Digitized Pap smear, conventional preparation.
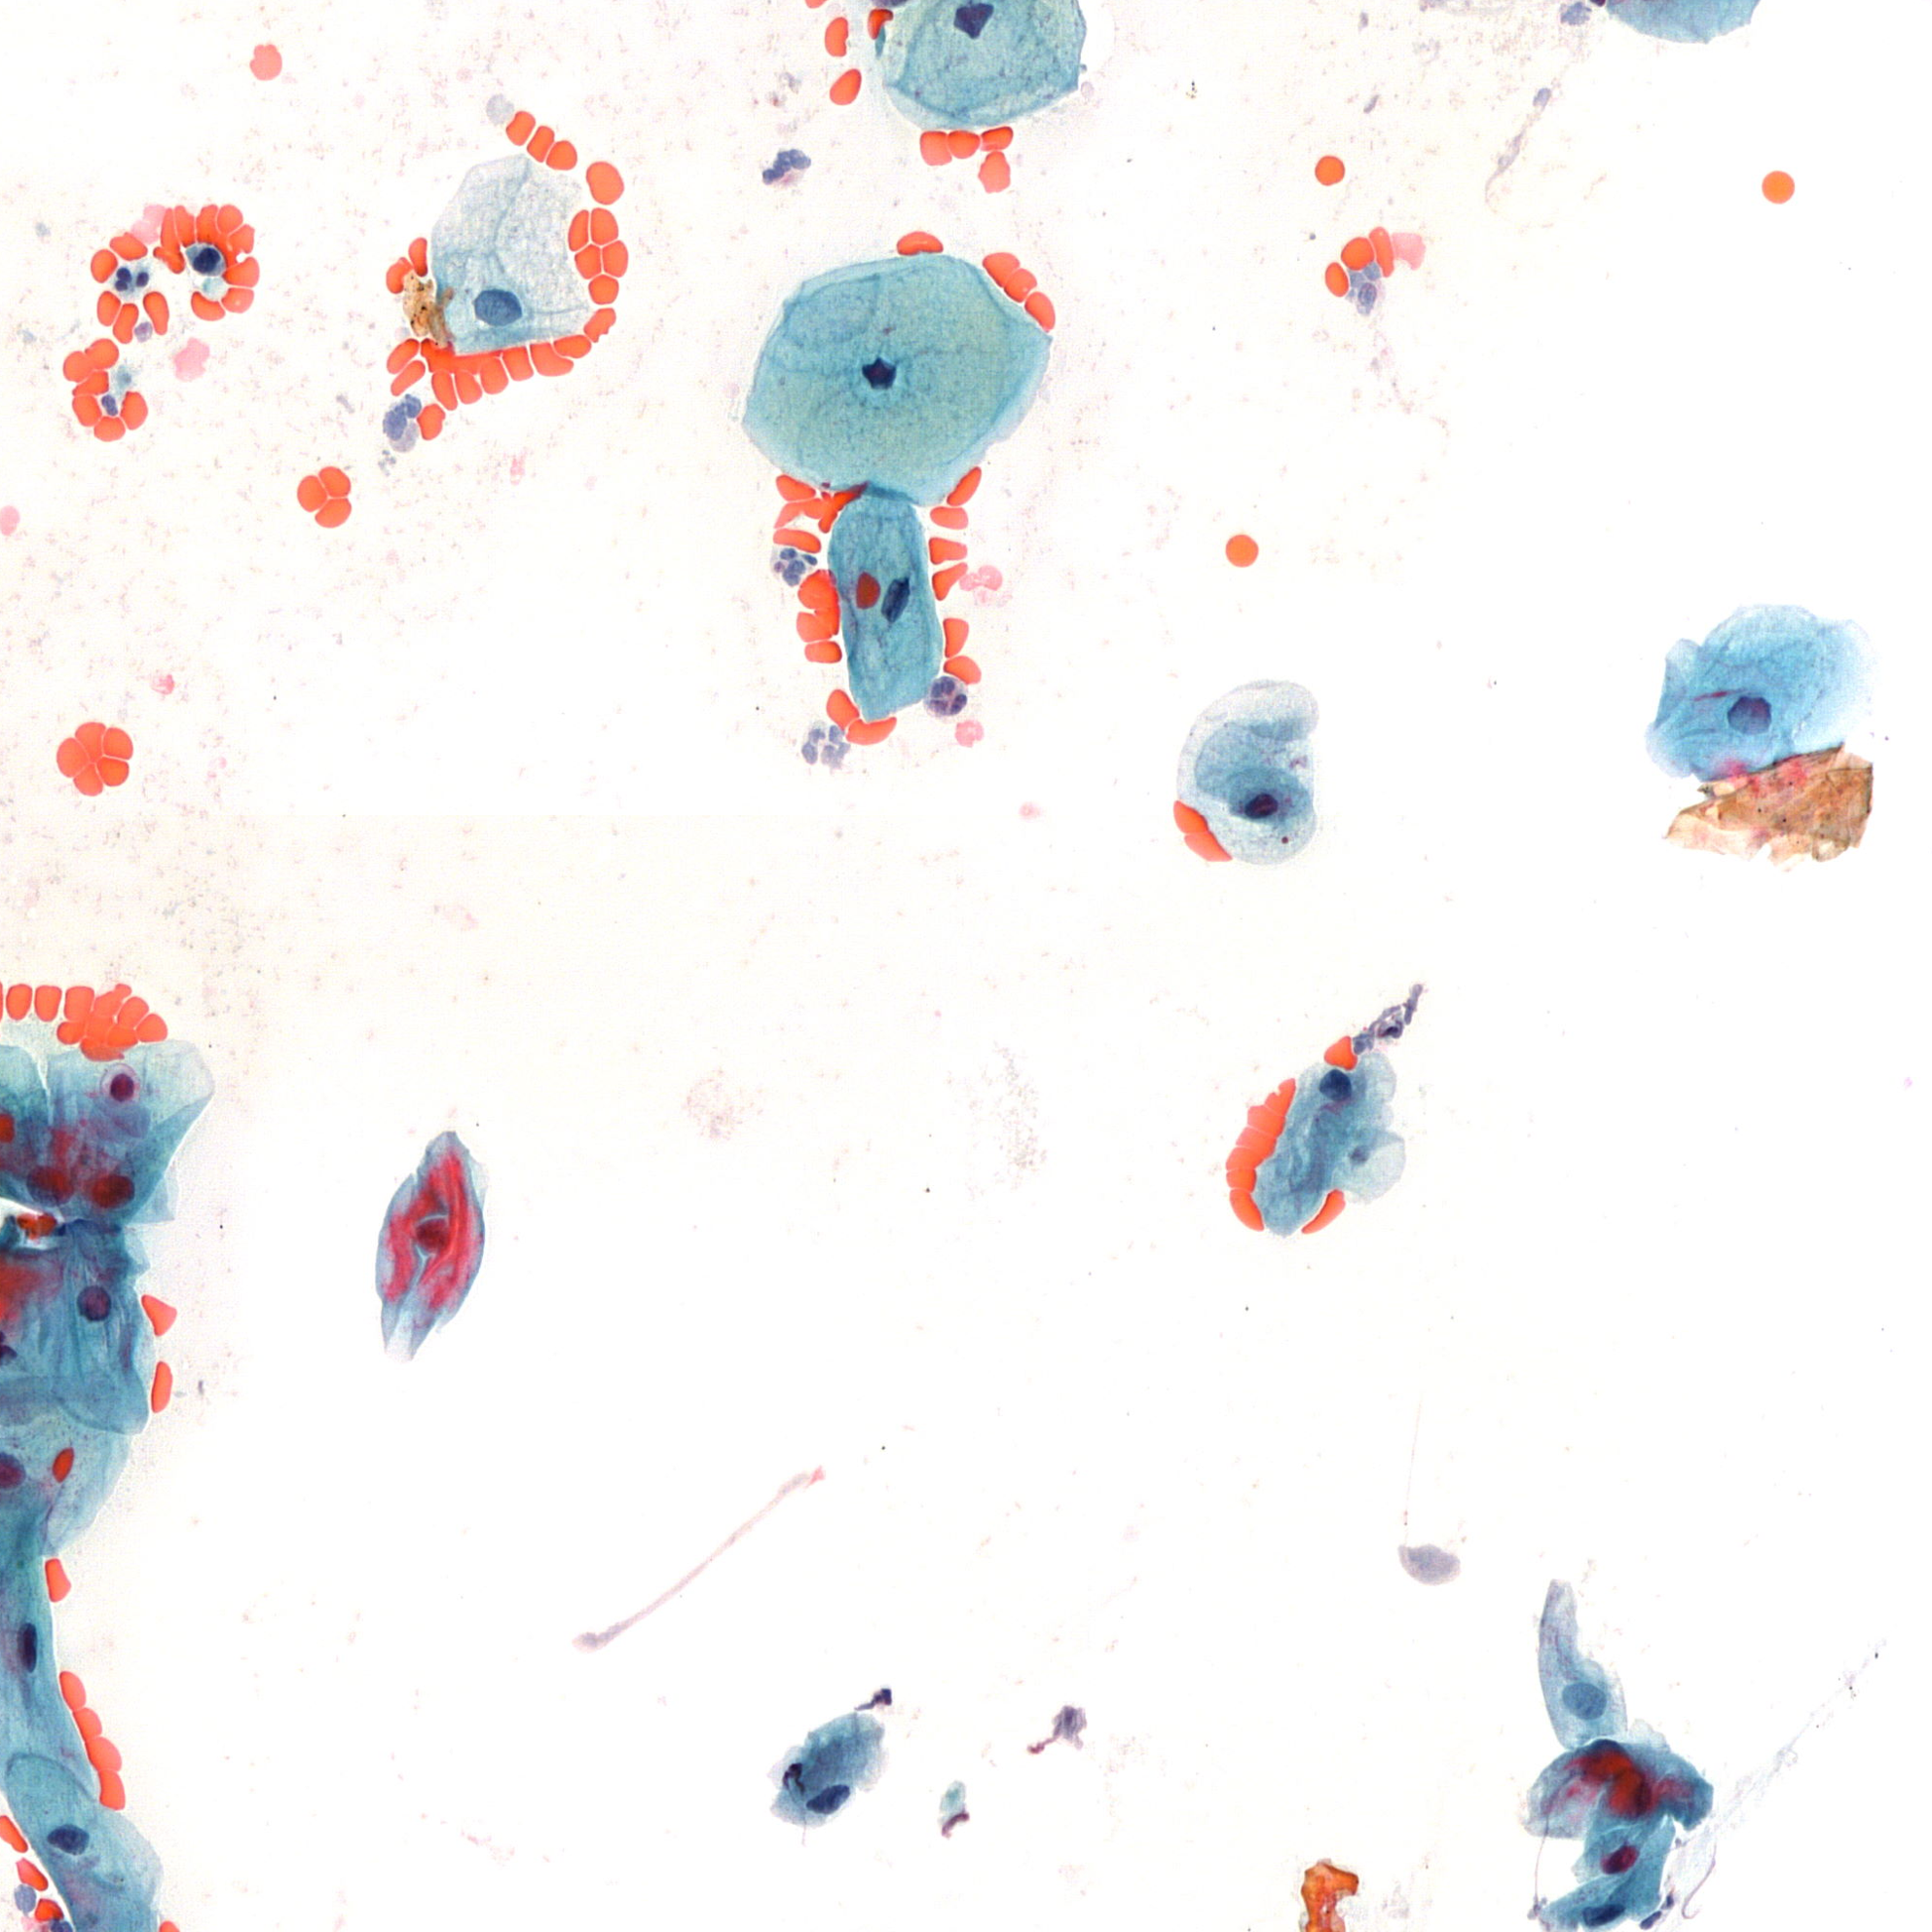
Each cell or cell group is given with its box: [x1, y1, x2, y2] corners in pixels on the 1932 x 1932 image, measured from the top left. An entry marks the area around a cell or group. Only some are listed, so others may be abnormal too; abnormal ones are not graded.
Abnormal epithelial cells: [802, 0, 1173, 222]; [1197, 977, 1479, 1280]; [0, 1568, 248, 1932]; [689, 1622, 978, 1909]